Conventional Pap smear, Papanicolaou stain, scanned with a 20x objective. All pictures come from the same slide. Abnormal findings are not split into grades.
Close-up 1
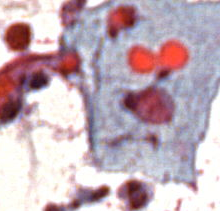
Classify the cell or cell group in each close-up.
Classified as normal, NILM.
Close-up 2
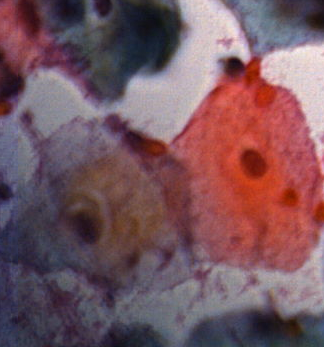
Normal, NILM.
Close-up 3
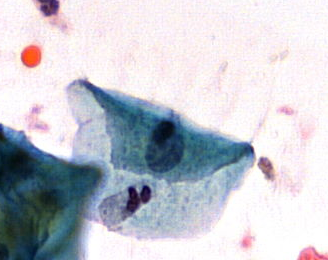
Classified as abnormal epithelial cells.
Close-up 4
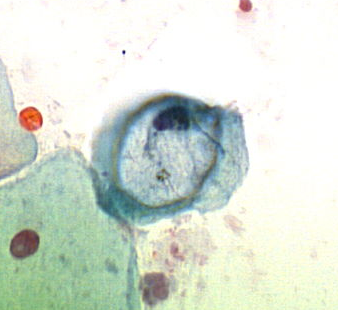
Read as normal, NILM.